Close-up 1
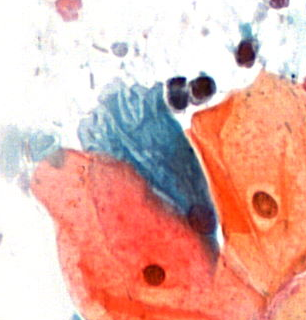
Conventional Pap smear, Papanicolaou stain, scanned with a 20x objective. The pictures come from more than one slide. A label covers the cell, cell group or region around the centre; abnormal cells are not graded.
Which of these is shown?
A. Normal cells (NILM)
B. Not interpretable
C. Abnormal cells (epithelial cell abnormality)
A. Normal cells (NILM)
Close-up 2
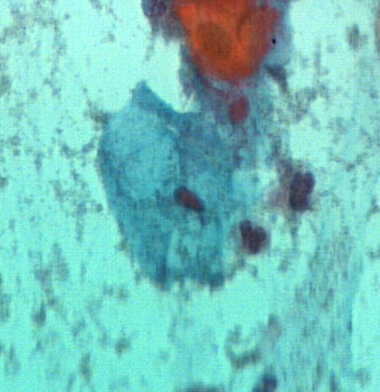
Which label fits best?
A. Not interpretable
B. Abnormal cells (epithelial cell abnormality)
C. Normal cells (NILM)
C. Normal cells (NILM)
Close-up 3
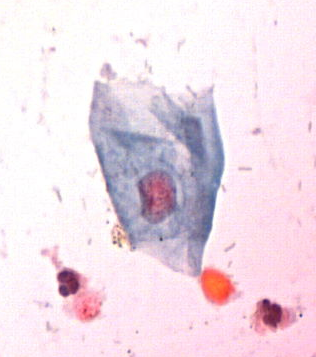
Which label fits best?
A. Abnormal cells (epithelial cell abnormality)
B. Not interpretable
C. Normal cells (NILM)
C. Normal cells (NILM)